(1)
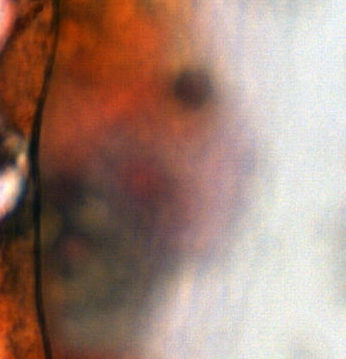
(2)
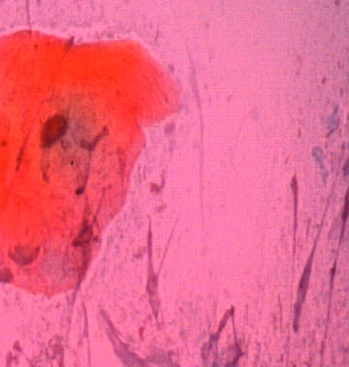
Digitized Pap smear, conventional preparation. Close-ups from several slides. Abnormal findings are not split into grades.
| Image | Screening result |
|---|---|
| 1 | not suitable for evaluation |
| 2 | normal cells (NILM) |